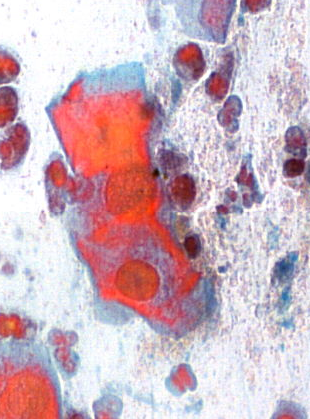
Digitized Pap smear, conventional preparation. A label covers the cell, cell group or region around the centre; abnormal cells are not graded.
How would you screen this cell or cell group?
Seen here: abnormal cells (epithelial cell abnormality).